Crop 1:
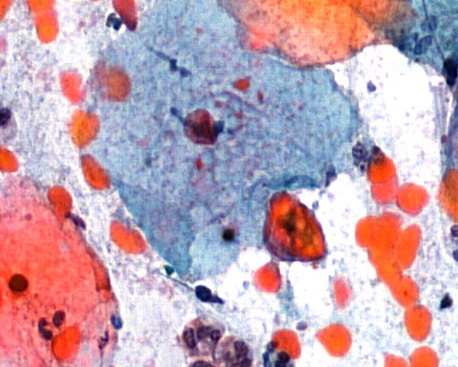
Papanicolaou-stained cervical smear.
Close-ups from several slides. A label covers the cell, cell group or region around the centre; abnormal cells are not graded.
Interpretation: normal, NILM.
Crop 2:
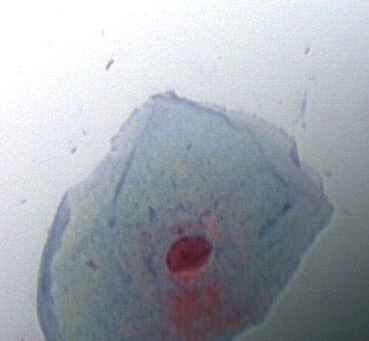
Read as normal, NILM.
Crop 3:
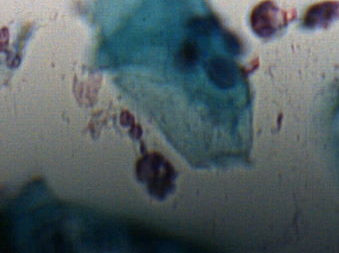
Interpretation: normal, NILM.